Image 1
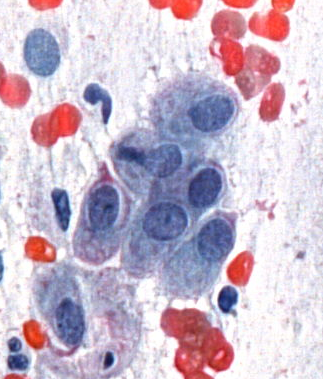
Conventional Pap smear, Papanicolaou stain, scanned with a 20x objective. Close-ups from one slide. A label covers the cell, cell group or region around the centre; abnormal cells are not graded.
Screening result: normal, NILM
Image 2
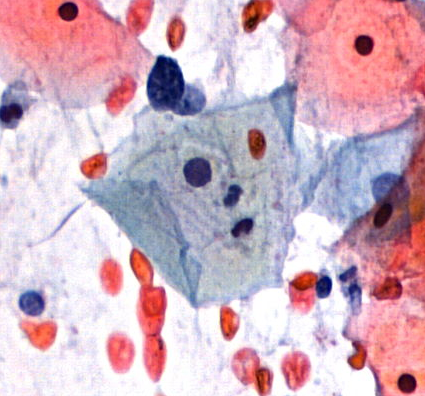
Screening result: normal, NILM
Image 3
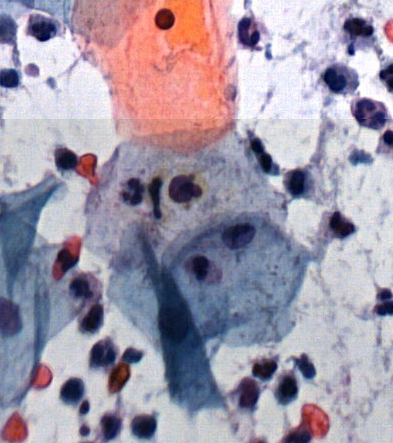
Screening result: normal, NILM
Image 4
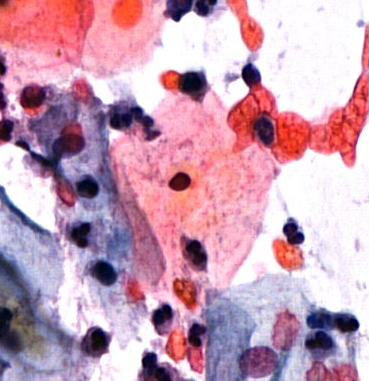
Screening result: normal, NILM
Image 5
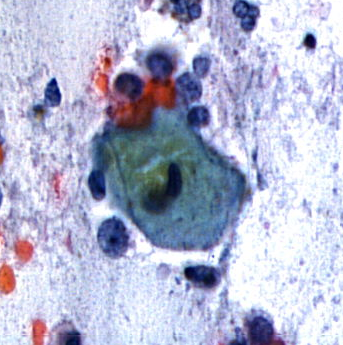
Screening result: normal, NILM
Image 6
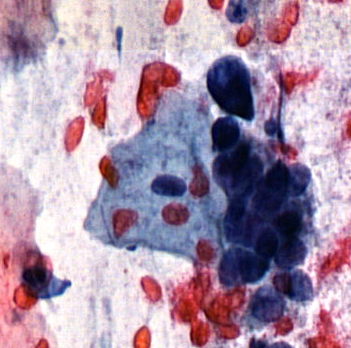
Screening result: abnormal epithelial cells
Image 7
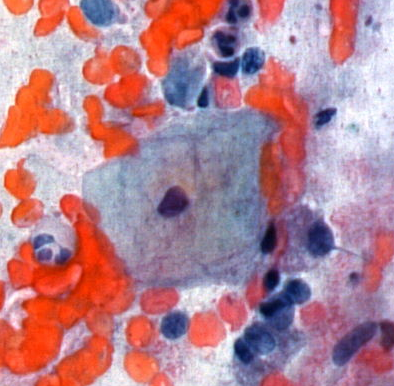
Screening result: normal, NILM
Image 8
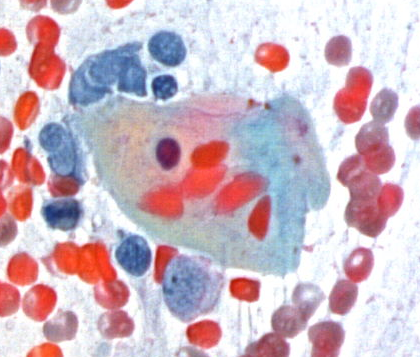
Screening result: normal, NILM